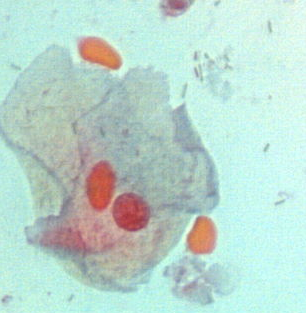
Conventional Pap smear, Papanicolaou stain, scanned with a 20x objective.
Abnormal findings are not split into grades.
Screening result: negative for intraepithelial lesion or malignancy (NILM)